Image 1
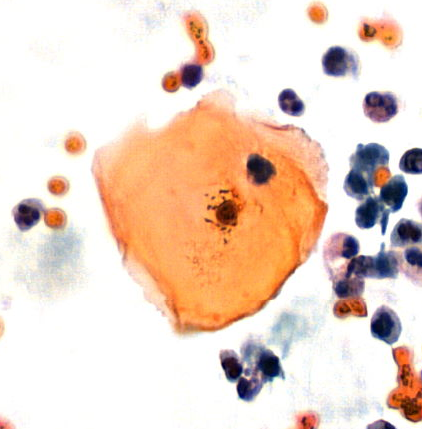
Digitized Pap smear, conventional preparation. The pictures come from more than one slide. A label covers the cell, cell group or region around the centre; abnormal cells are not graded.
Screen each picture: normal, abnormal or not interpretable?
Interpretation: no epithelial abnormality (NILM).
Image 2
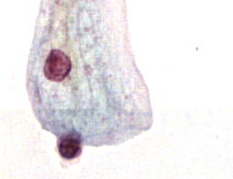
Interpretation: no epithelial abnormality (NILM).
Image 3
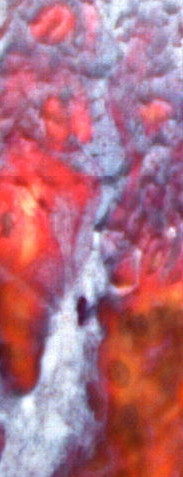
Read as unsuitable for assessment.
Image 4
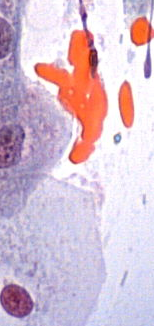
Classified as unsuitable for assessment.
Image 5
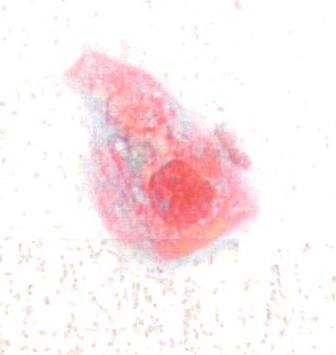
Epithelial cell abnormality.
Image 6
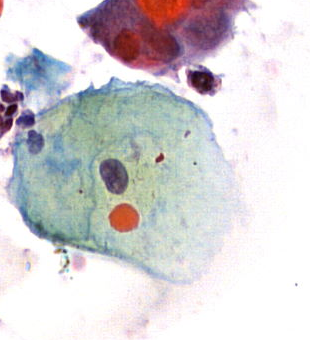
No epithelial abnormality (NILM).
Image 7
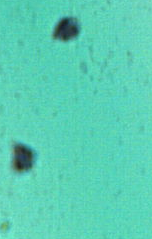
Read as unsuitable for assessment.
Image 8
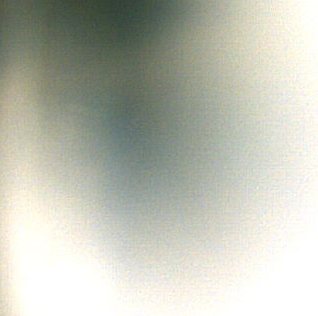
Seen here: unsuitable for assessment.